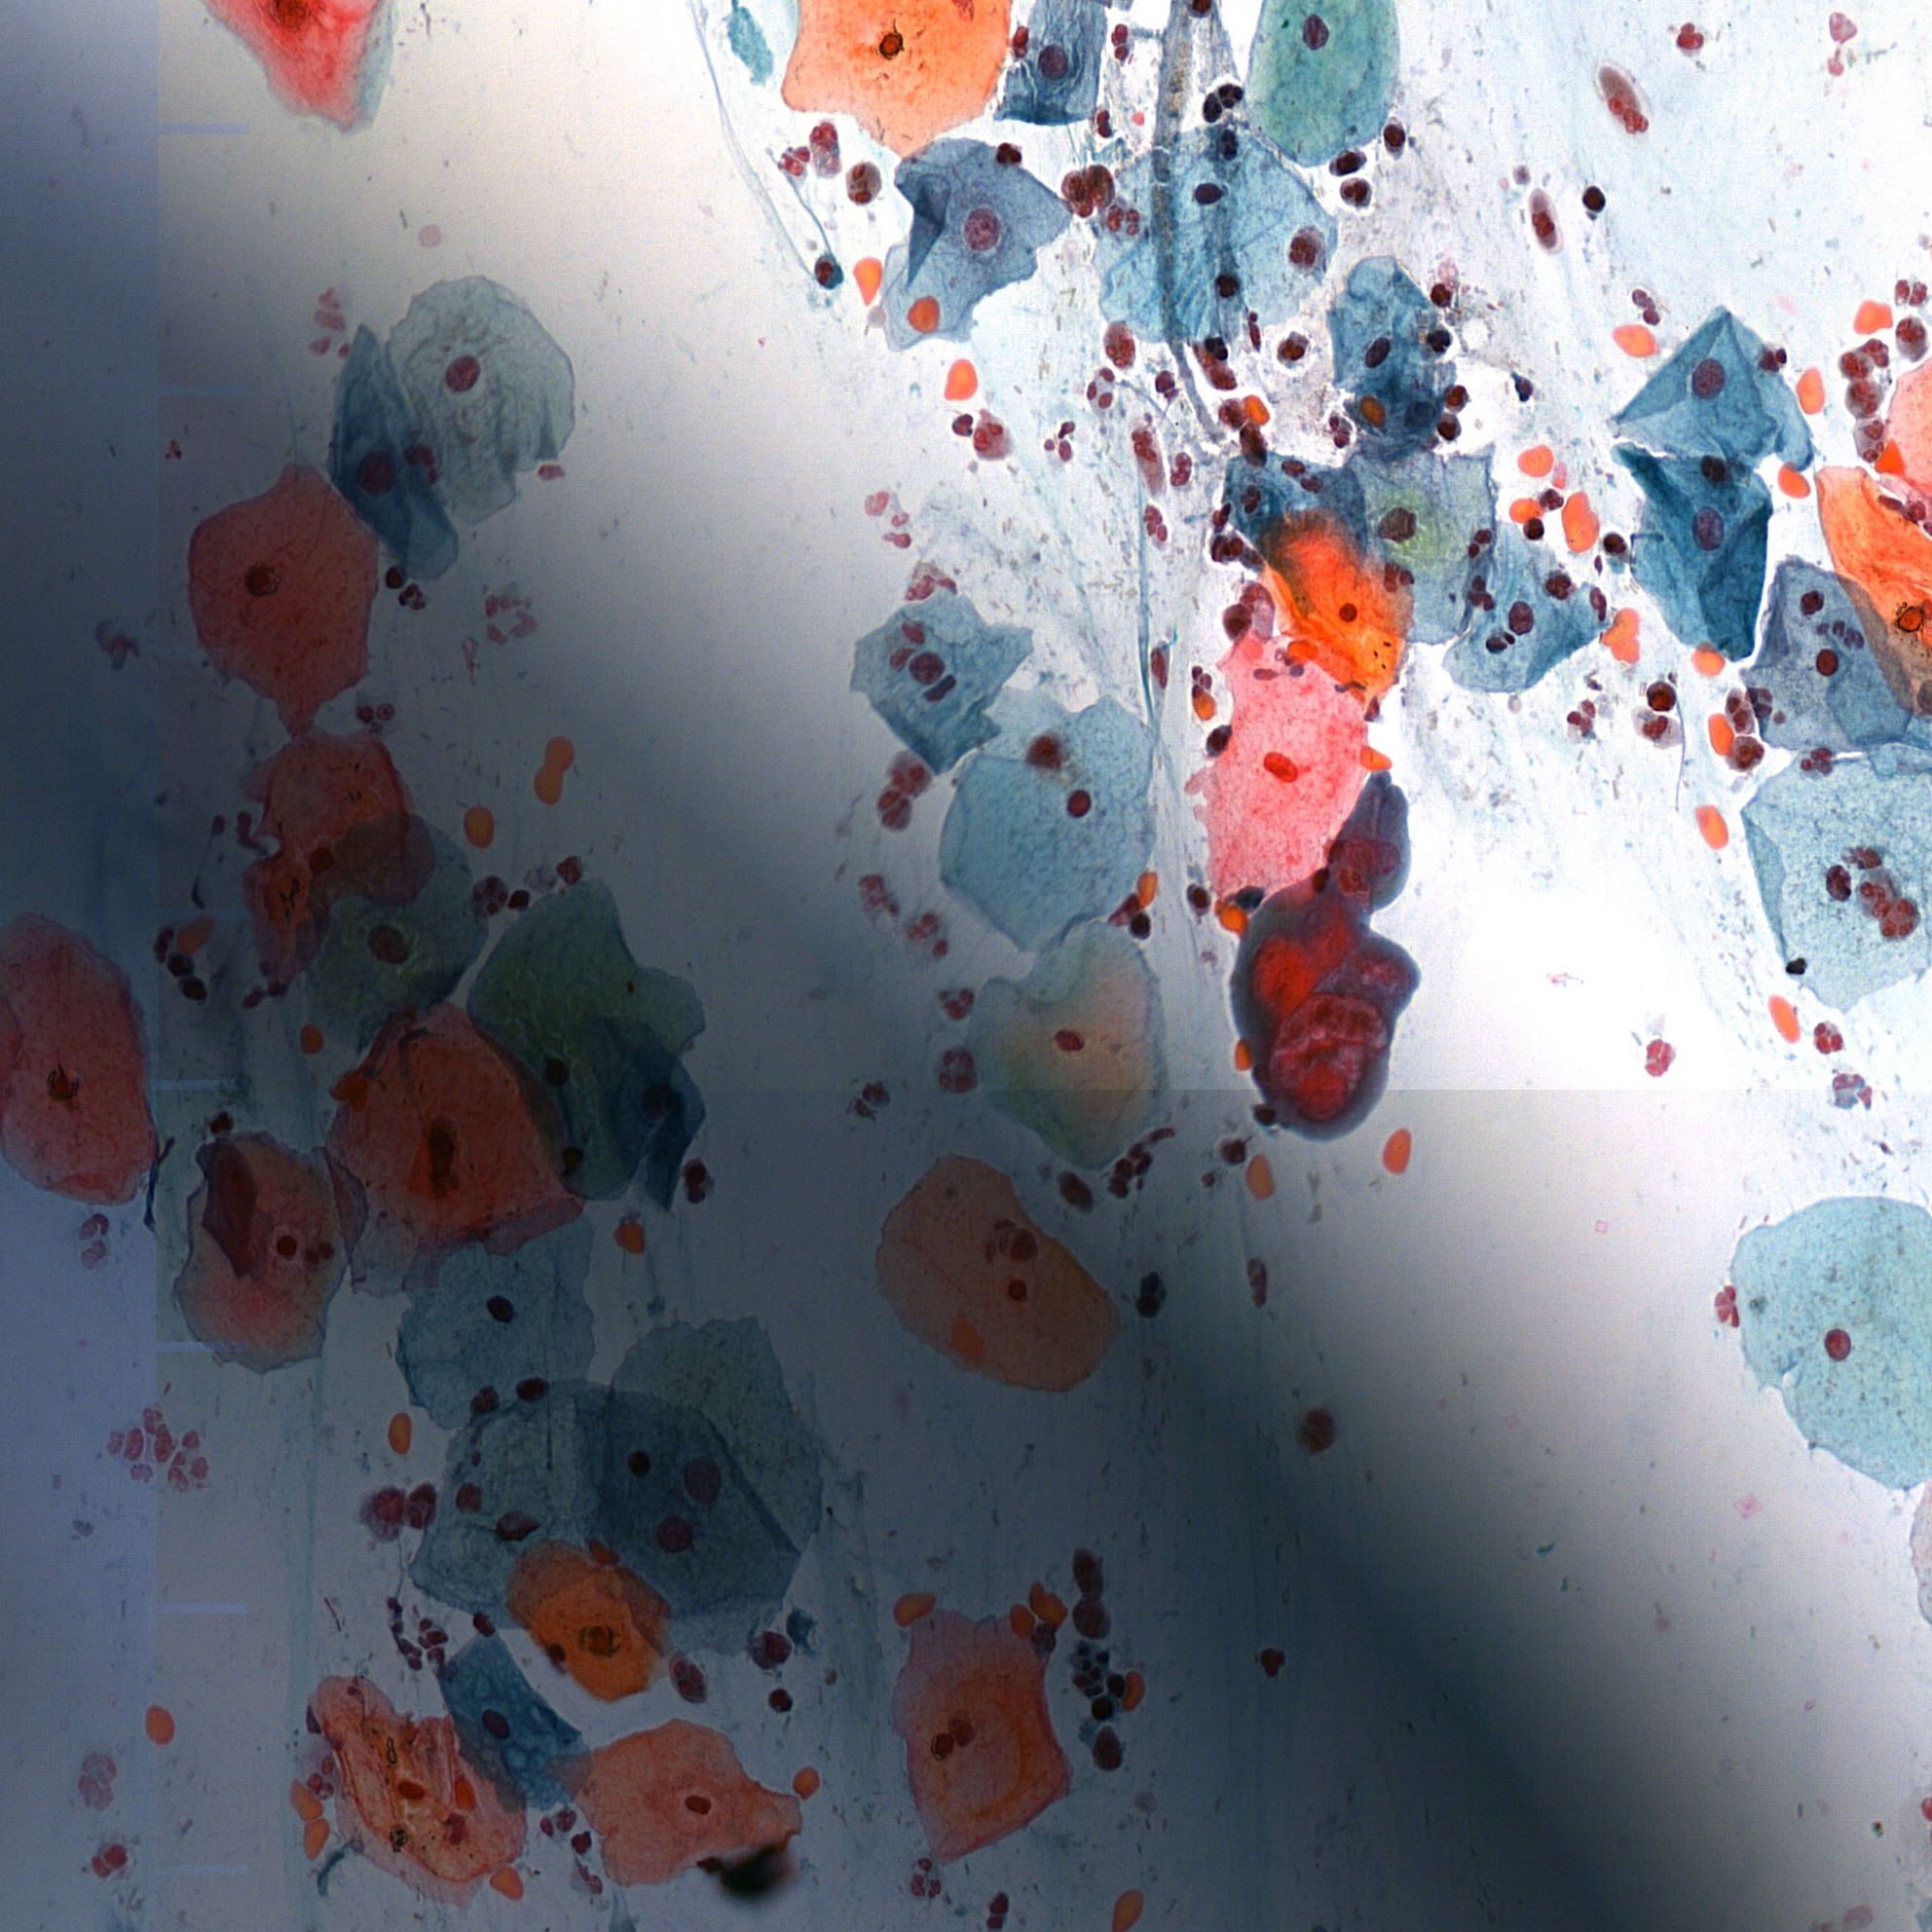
Digitized Pap smear, conventional preparation.
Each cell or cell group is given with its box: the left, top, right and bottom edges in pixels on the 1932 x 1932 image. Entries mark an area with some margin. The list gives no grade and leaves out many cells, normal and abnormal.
Epithelial cell abnormality at left=1154, top=674, right=1494, bottom=1003